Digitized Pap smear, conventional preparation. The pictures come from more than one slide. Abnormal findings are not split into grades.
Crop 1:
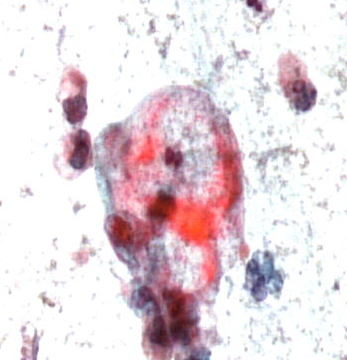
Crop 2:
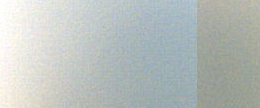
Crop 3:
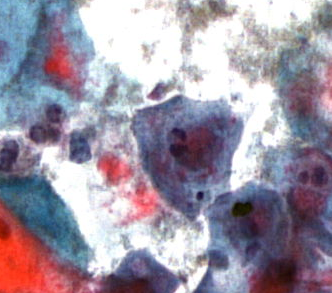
{"crop_1": "normal cells (NILM)", "crop_2": "not interpretable", "crop_3": "abnormal cells (epithelial cell abnormality)"}